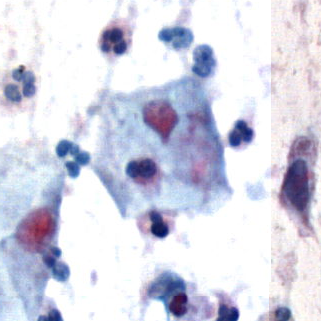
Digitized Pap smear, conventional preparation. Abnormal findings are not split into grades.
Classified as not suitable for evaluation.